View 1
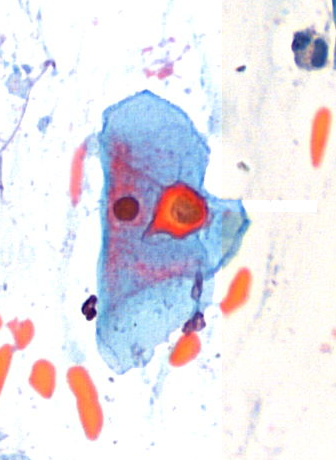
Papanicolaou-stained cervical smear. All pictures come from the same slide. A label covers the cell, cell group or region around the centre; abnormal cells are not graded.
Screening result: negative for intraepithelial lesion or malignancy (NILM)
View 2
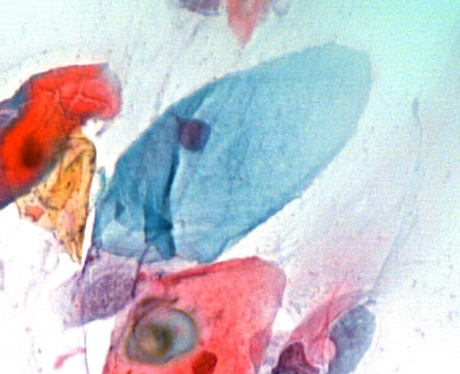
Screening result: negative for intraepithelial lesion or malignancy (NILM)
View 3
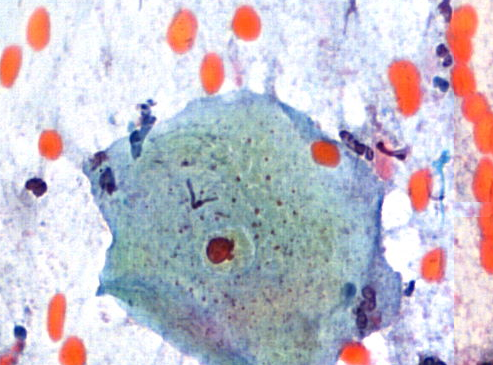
Screening result: negative for intraepithelial lesion or malignancy (NILM)
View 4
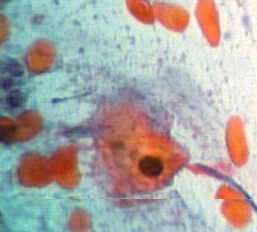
Screening result: unsuitable for assessment
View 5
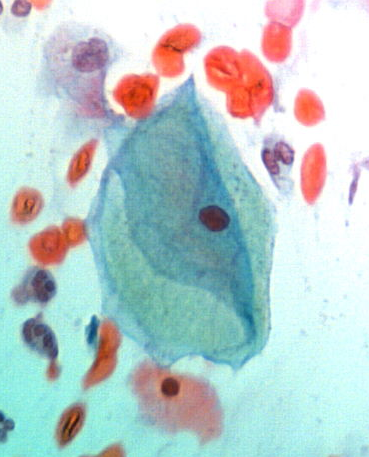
Screening result: negative for intraepithelial lesion or malignancy (NILM)